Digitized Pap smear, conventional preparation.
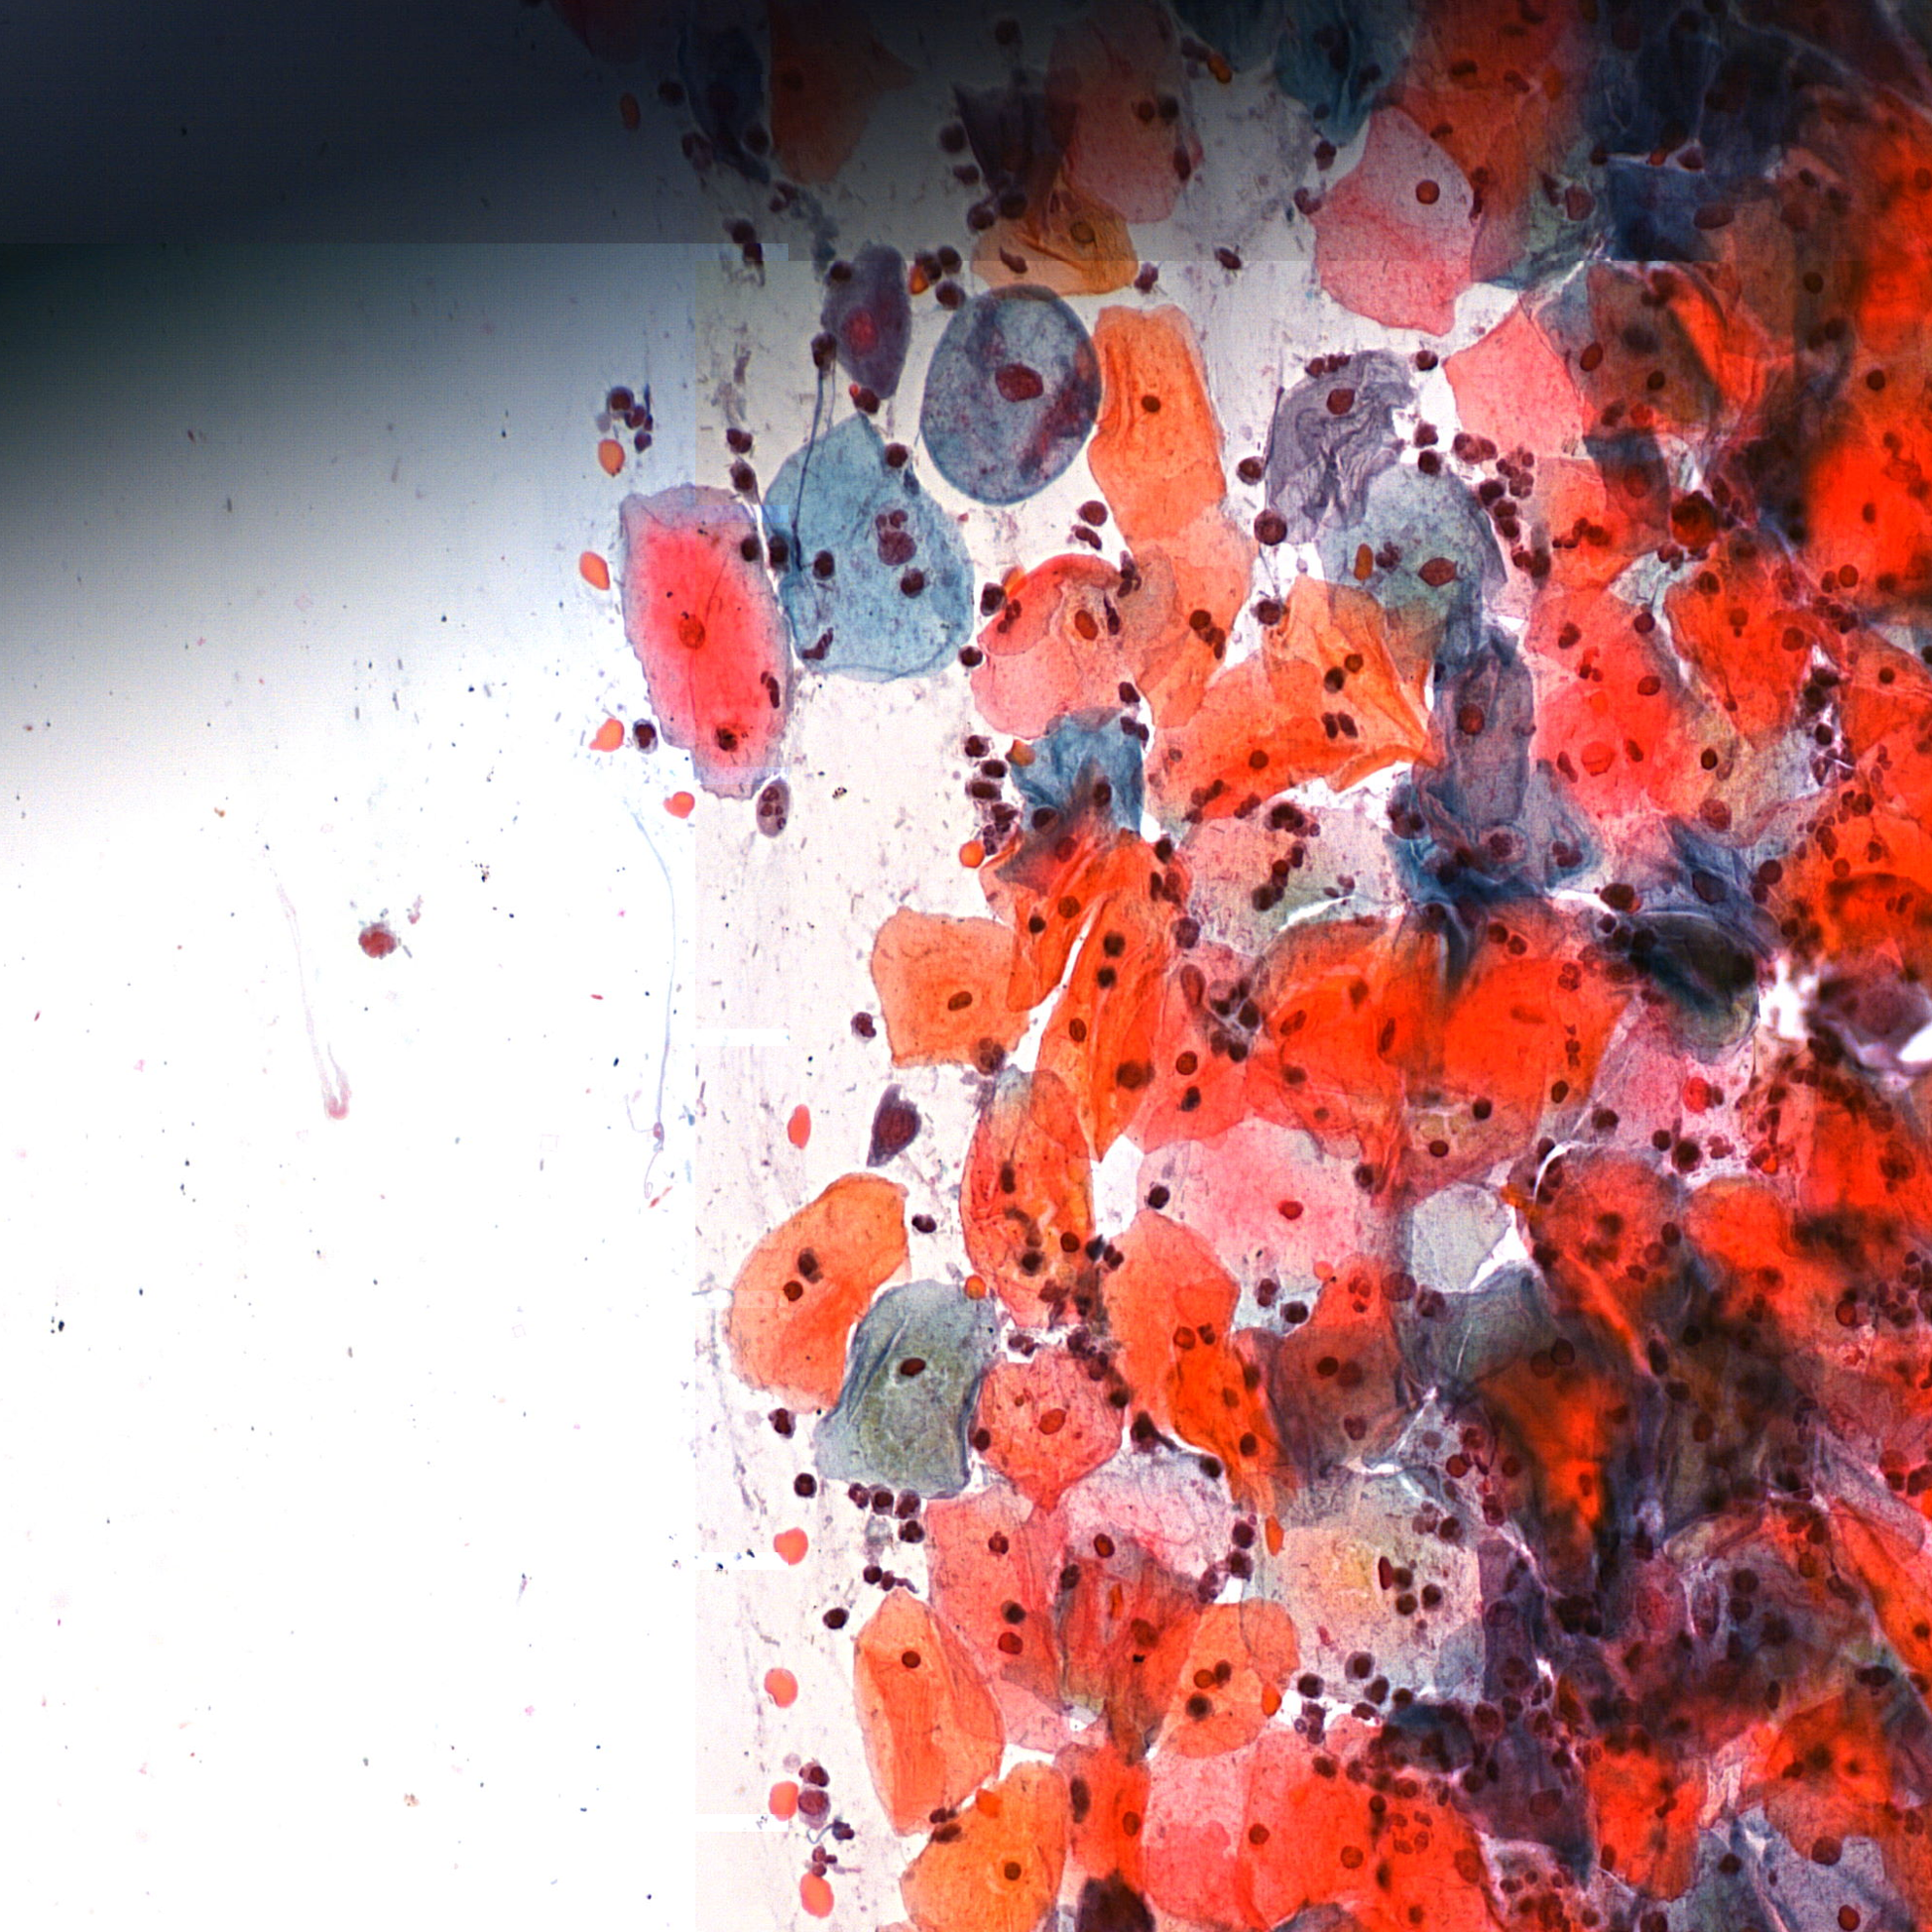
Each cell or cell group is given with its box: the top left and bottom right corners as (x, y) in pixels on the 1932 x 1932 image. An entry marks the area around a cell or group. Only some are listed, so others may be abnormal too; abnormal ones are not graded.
1. No epithelial abnormality (NILM): (727, 1194), (1094, 1581)
2. No epithelial abnormality (NILM): (1161, 1238), (1490, 1590)